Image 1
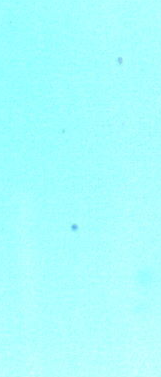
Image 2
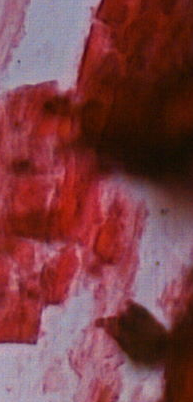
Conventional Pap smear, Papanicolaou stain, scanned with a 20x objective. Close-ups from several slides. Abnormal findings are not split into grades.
{"image_1": "not interpretable", "image_2": "not interpretable"}